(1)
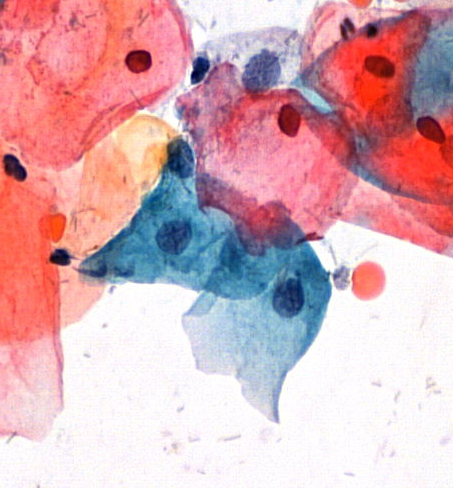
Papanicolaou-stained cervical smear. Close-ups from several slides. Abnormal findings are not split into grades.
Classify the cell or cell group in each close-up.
Interpretation: negative for intraepithelial lesion or malignancy (NILM).
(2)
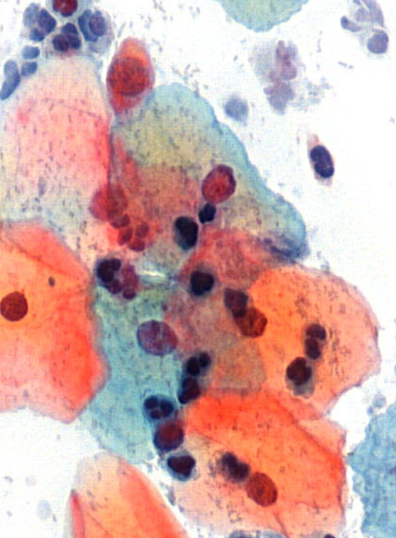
Classified as negative for intraepithelial lesion or malignancy (NILM).